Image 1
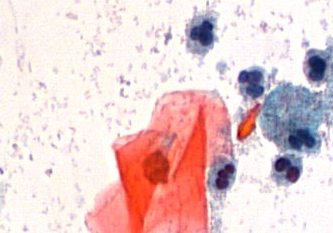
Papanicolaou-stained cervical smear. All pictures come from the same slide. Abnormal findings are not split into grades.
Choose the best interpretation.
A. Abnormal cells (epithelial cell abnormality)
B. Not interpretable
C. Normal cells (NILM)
C. Normal cells (NILM)
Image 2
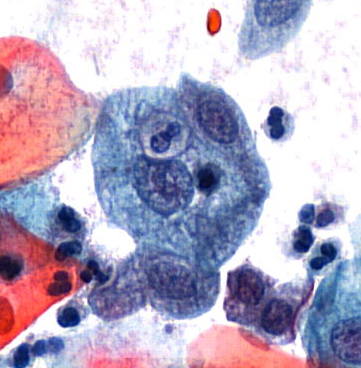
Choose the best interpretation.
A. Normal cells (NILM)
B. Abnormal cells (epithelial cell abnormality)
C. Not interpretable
B. Abnormal cells (epithelial cell abnormality)
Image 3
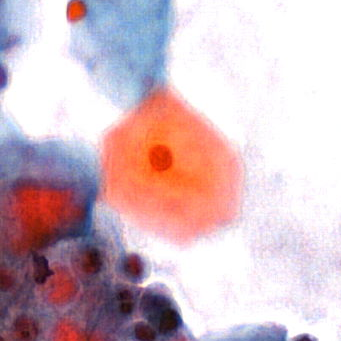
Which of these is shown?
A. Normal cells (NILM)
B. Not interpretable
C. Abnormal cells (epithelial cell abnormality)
A. Normal cells (NILM)